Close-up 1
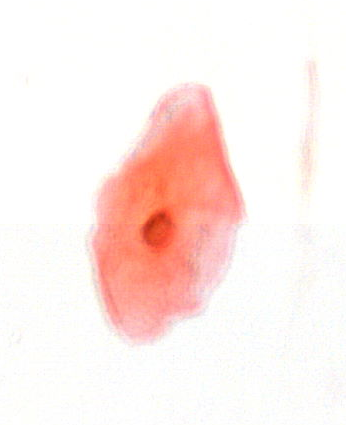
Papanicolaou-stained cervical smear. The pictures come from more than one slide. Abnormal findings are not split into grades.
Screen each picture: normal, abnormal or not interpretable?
Read as no epithelial abnormality (NILM).
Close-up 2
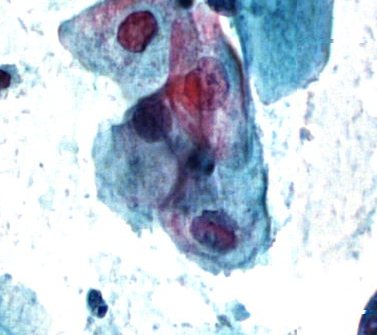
Abnormal cells (epithelial cell abnormality).
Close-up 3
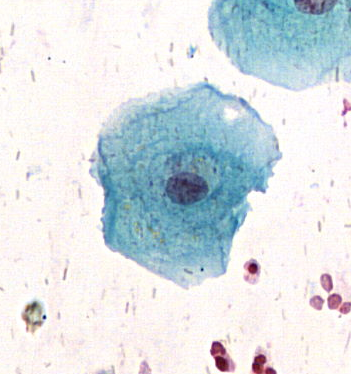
No epithelial abnormality (NILM).
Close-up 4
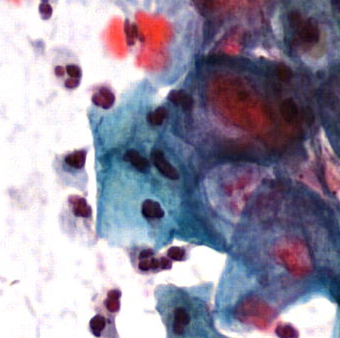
Read as abnormal cells (epithelial cell abnormality).